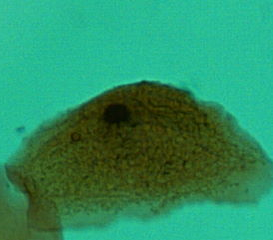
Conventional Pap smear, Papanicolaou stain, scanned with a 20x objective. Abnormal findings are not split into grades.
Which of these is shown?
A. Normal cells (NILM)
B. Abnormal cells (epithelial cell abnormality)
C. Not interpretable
A. Normal cells (NILM)